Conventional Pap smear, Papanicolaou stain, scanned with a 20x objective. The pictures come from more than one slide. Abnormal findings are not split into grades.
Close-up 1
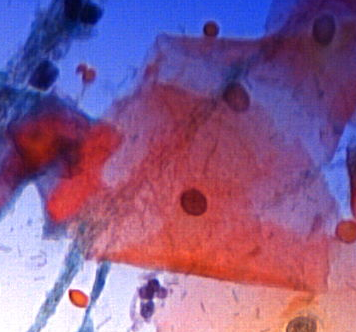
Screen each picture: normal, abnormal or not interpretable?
Interpretation: normal cells (NILM).
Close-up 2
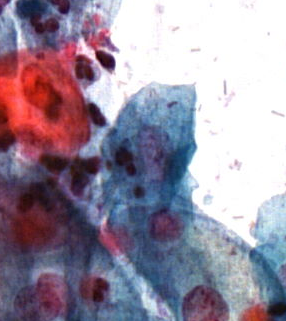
Interpretation: epithelial cell abnormality.
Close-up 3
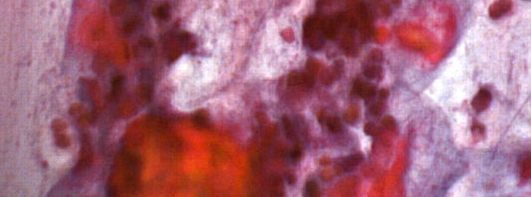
Seen here: unsuitable for assessment.
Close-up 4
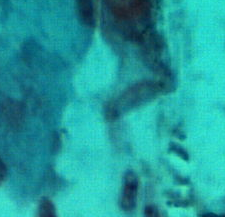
Unsuitable for assessment.
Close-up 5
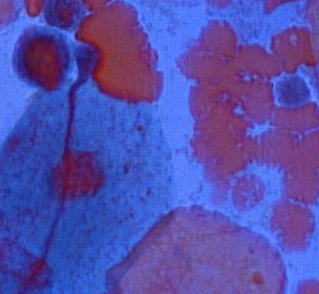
Seen here: unsuitable for assessment.
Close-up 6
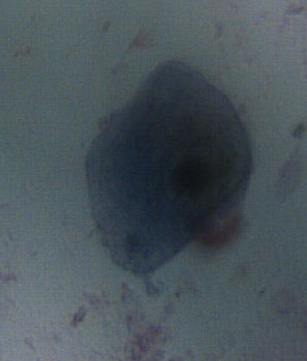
Classified as unsuitable for assessment.